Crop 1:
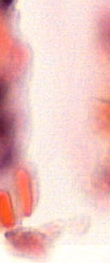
Cervical cytology (conventional smear), Papanicolaou stain.
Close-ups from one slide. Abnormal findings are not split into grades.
Not interpretable.
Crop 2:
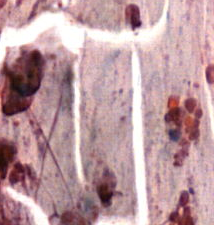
Read as not interpretable.
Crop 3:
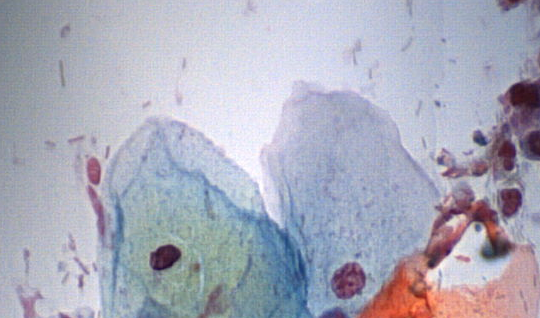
Read as negative for intraepithelial lesion or malignancy (NILM).
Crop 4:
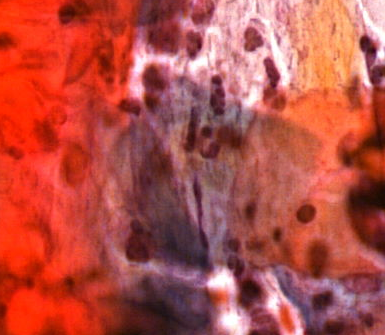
Read as not interpretable.
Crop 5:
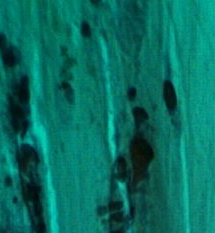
Interpretation: not interpretable.
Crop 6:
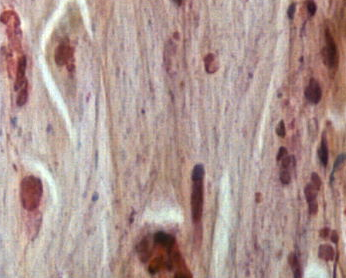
Not interpretable.